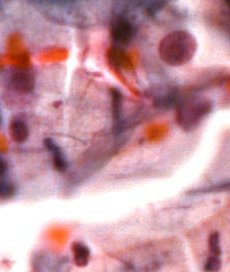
Conventional Pap smear, Papanicolaou stain, scanned with a 20x objective.
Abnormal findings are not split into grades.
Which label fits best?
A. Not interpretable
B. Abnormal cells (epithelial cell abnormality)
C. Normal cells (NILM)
A. Not interpretable